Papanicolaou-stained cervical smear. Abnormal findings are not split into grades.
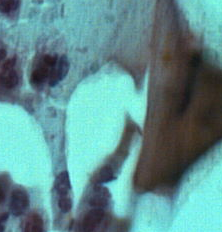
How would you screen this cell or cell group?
Not suitable for evaluation.